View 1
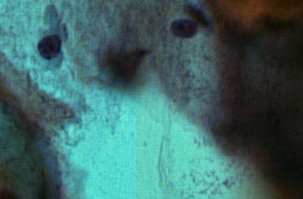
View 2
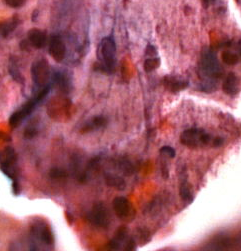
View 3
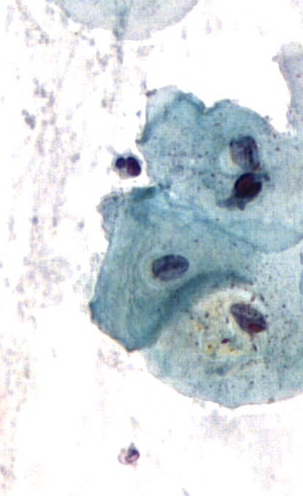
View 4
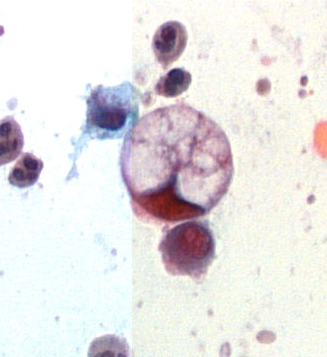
Cervical cytology (conventional smear), Papanicolaou stain.
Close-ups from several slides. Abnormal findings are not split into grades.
View 1: unsuitable for assessment
View 2: unsuitable for assessment
View 3: normal cells (NILM)
View 4: unsuitable for assessment